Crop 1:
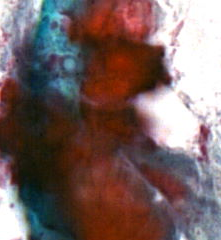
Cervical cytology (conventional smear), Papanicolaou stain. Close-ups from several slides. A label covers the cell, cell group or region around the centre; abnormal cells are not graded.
Classified as unsuitable for assessment.
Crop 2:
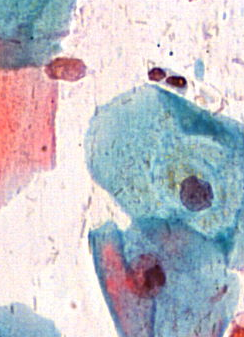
Classified as normal cells (NILM).
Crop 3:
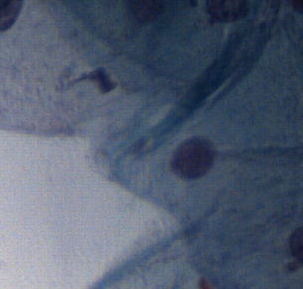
Read as normal cells (NILM).
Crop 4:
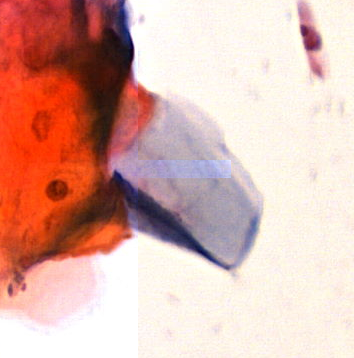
Unsuitable for assessment.
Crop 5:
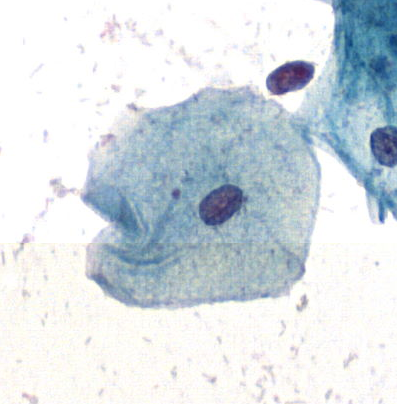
Seen here: normal cells (NILM).
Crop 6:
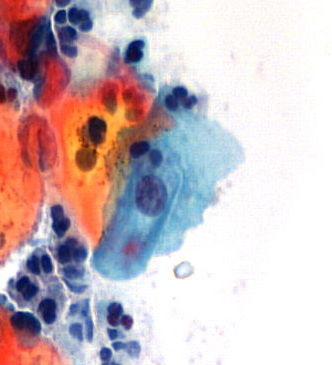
Classified as normal cells (NILM).
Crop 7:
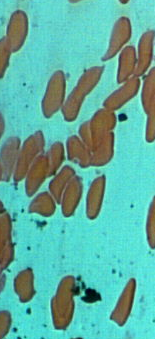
Interpretation: unsuitable for assessment.
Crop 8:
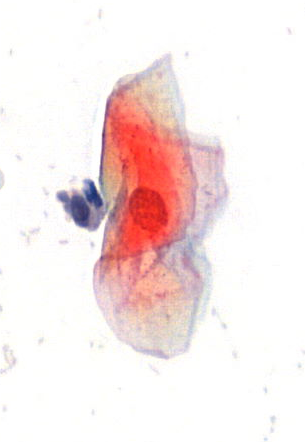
Read as normal cells (NILM).